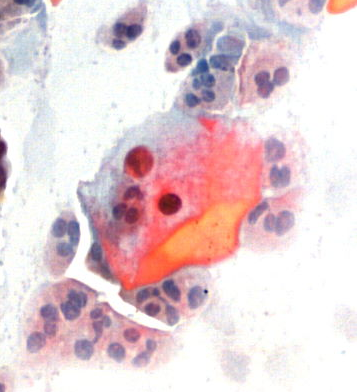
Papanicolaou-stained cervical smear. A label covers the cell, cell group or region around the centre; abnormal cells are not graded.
No epithelial abnormality (NILM).